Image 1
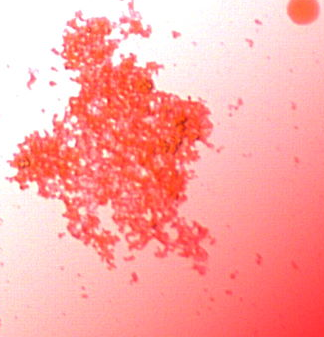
Cervical cytology (conventional smear), Papanicolaou stain.
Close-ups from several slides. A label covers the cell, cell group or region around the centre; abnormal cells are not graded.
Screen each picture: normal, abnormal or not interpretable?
Interpretation: not interpretable.
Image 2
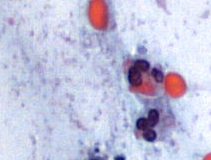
Seen here: not interpretable.
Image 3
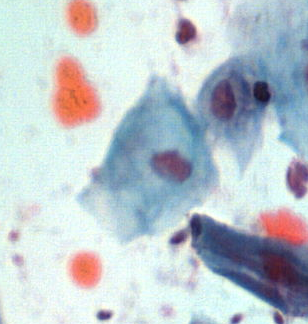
No epithelial abnormality (NILM).
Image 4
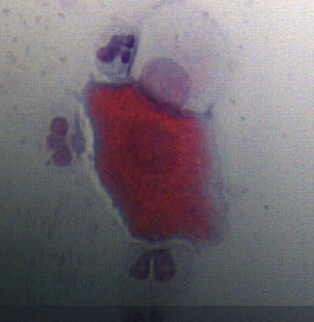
Abnormal cells (epithelial cell abnormality).
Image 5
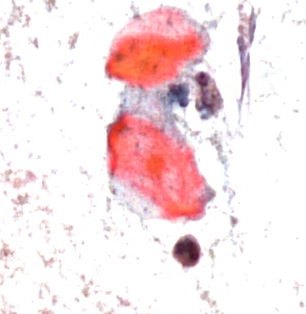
Not interpretable.
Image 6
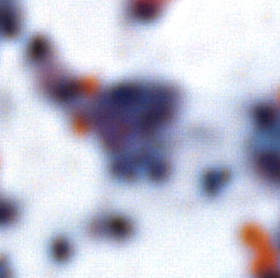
Not interpretable.
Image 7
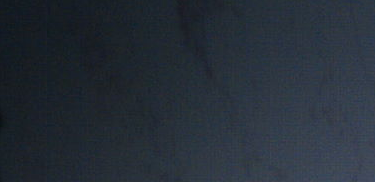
Read as not interpretable.
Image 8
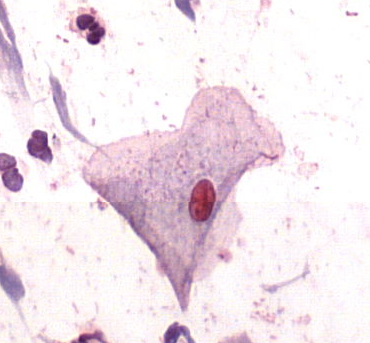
Seen here: no epithelial abnormality (NILM).